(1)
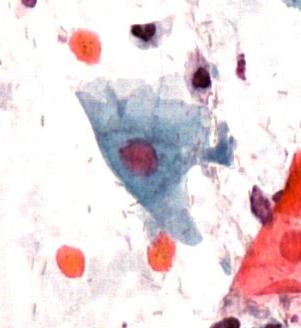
Digitized Pap smear, conventional preparation.
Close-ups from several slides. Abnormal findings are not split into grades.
Screening result: normal, NILM
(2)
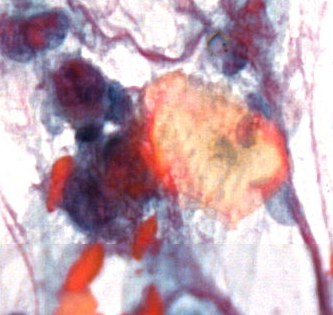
Screening result: abnormal cells (epithelial cell abnormality)